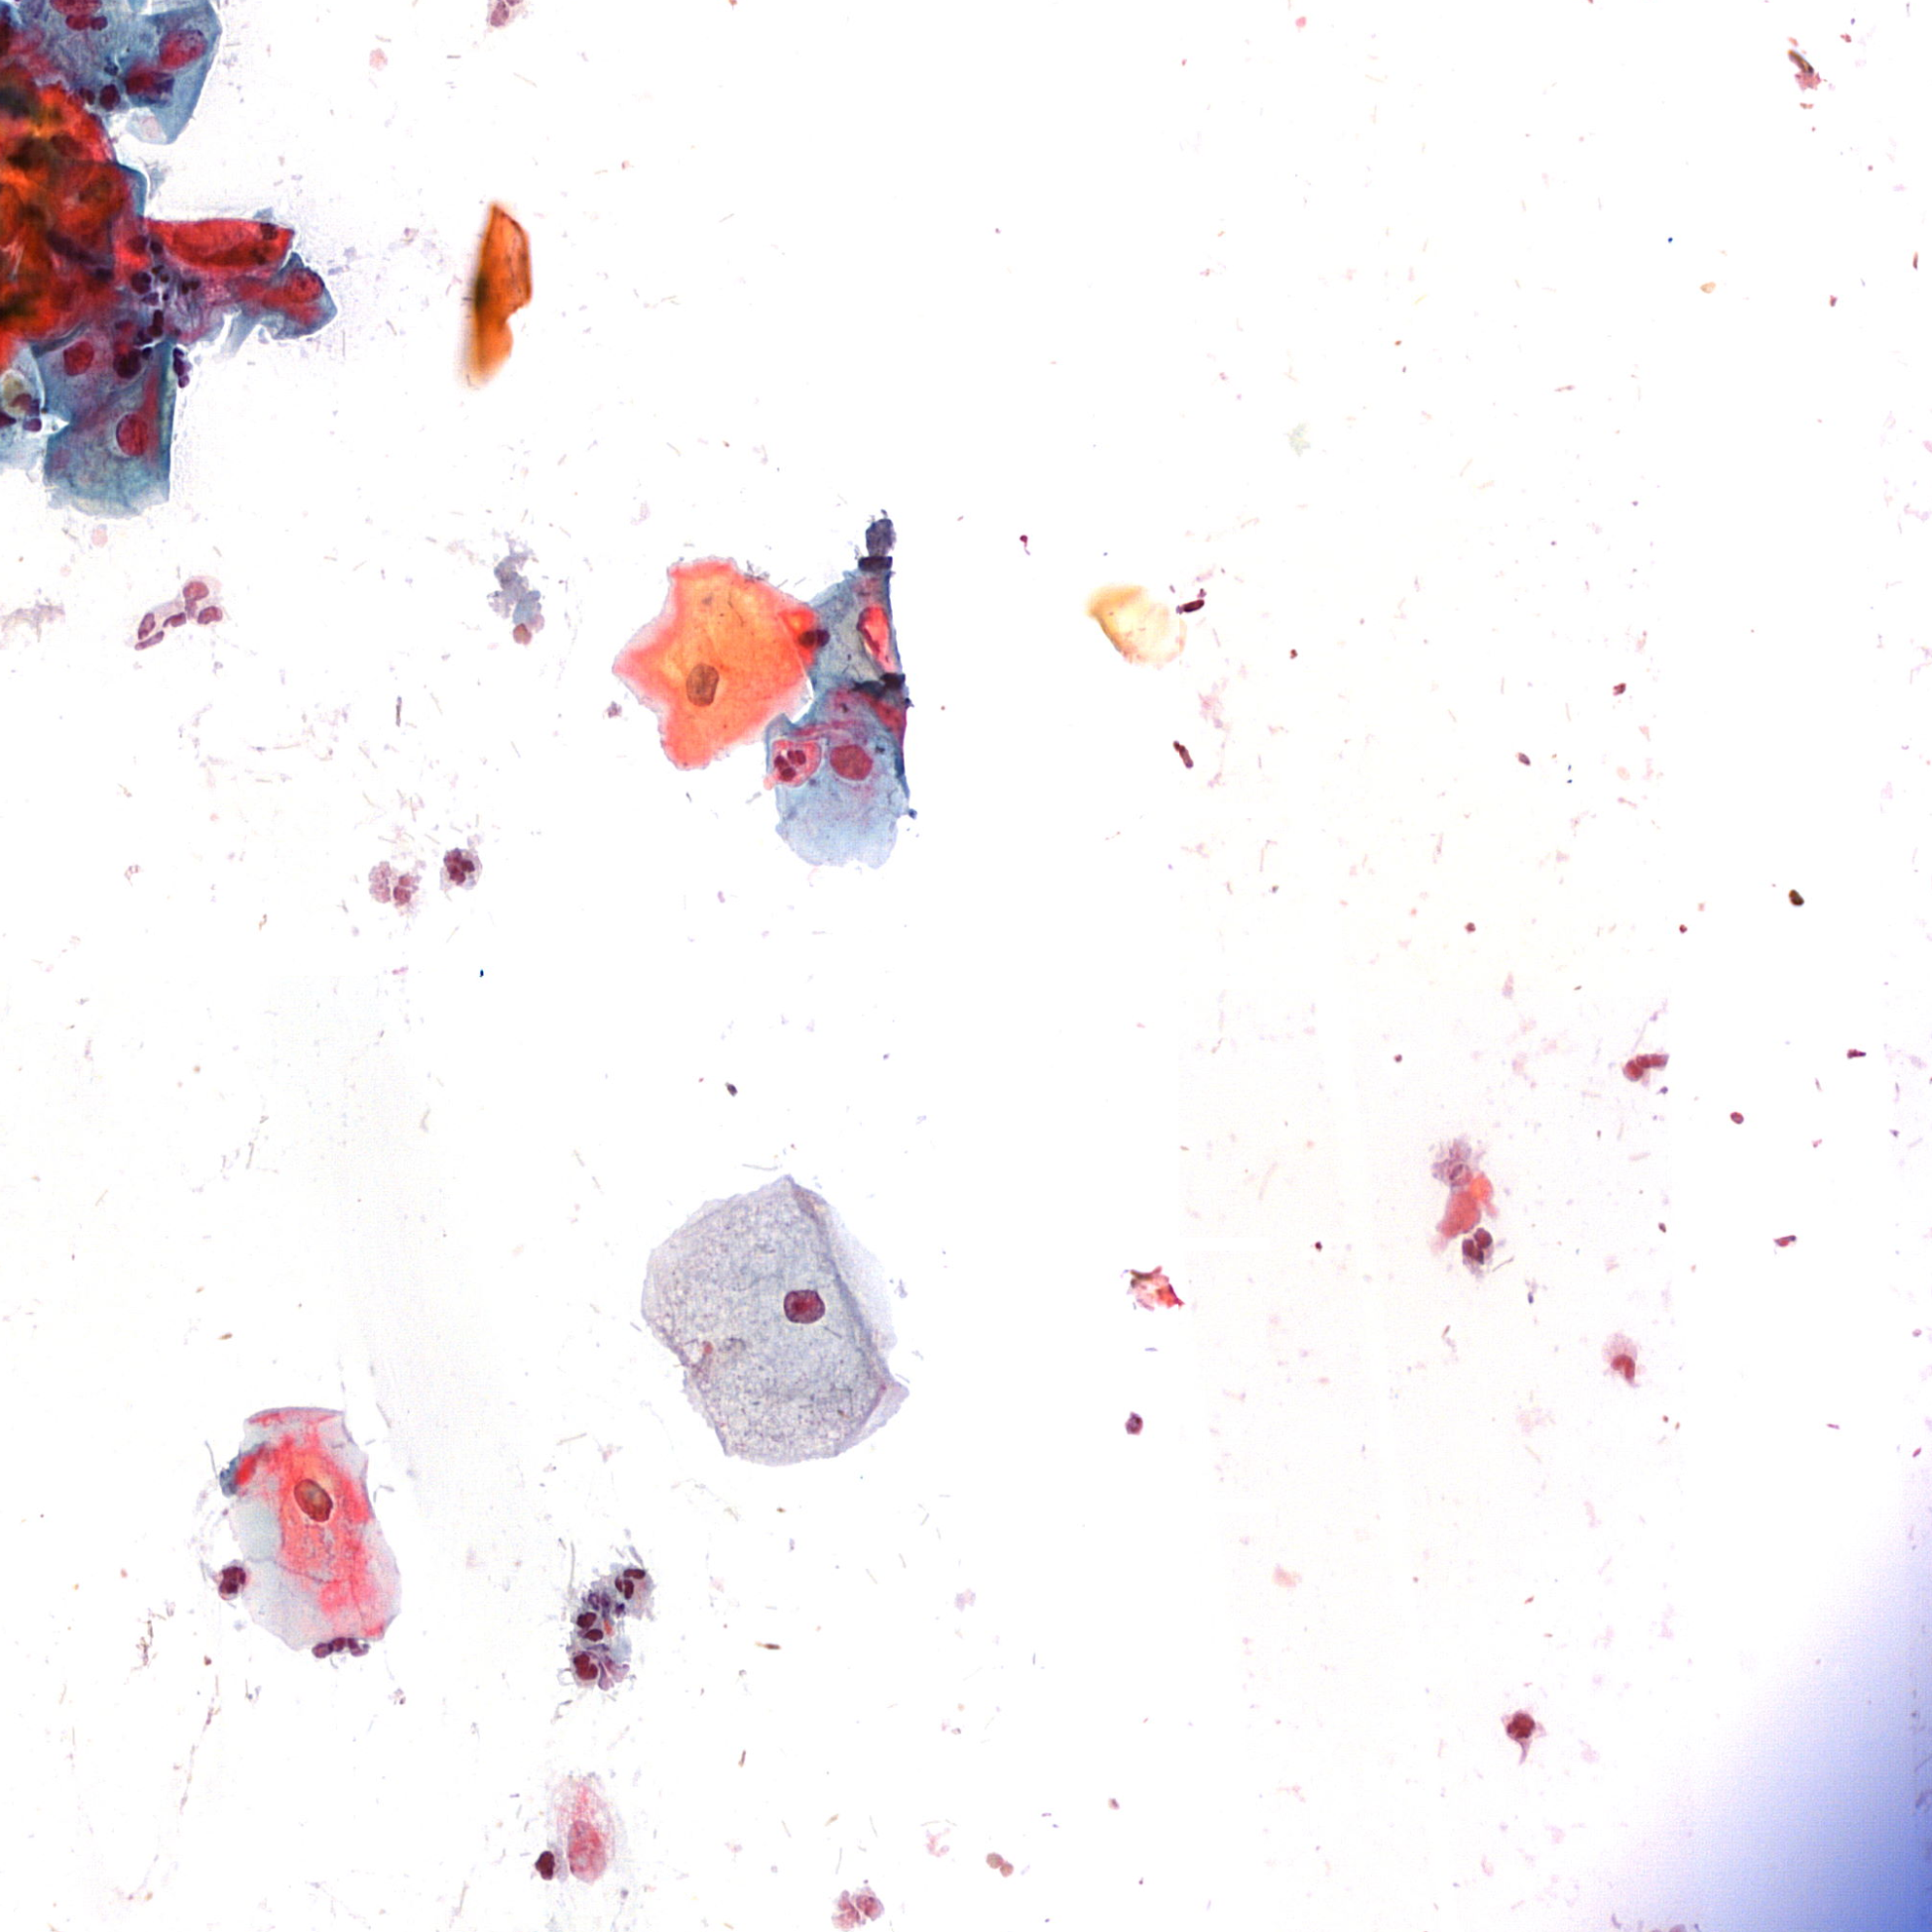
Cervical cytology (conventional smear), Papanicolaou stain.
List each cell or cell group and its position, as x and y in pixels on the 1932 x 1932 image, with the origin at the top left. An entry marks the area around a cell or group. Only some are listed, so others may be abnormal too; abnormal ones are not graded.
1. Abnormal epithelial cells: x=143, y=62
2. Normal cells (NILM): x=108, y=413
3. Normal cells (NILM): x=841, y=716
4. Normal cells (NILM): x=786, y=1325
5. Normal cells (NILM): x=318, y=1535